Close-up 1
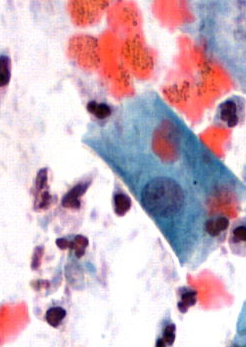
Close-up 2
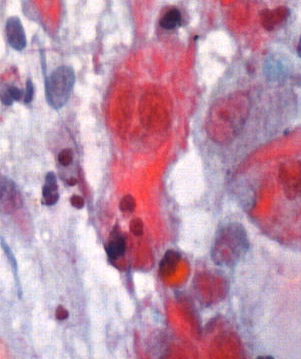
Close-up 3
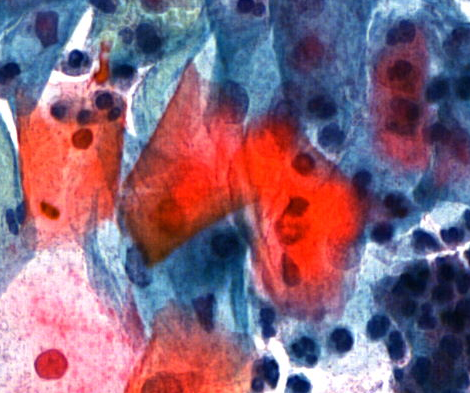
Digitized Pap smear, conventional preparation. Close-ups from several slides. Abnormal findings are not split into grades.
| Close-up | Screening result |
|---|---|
| 1 | negative for intraepithelial lesion or malignancy (NILM) |
| 2 | unsuitable for assessment |
| 3 | negative for intraepithelial lesion or malignancy (NILM) |